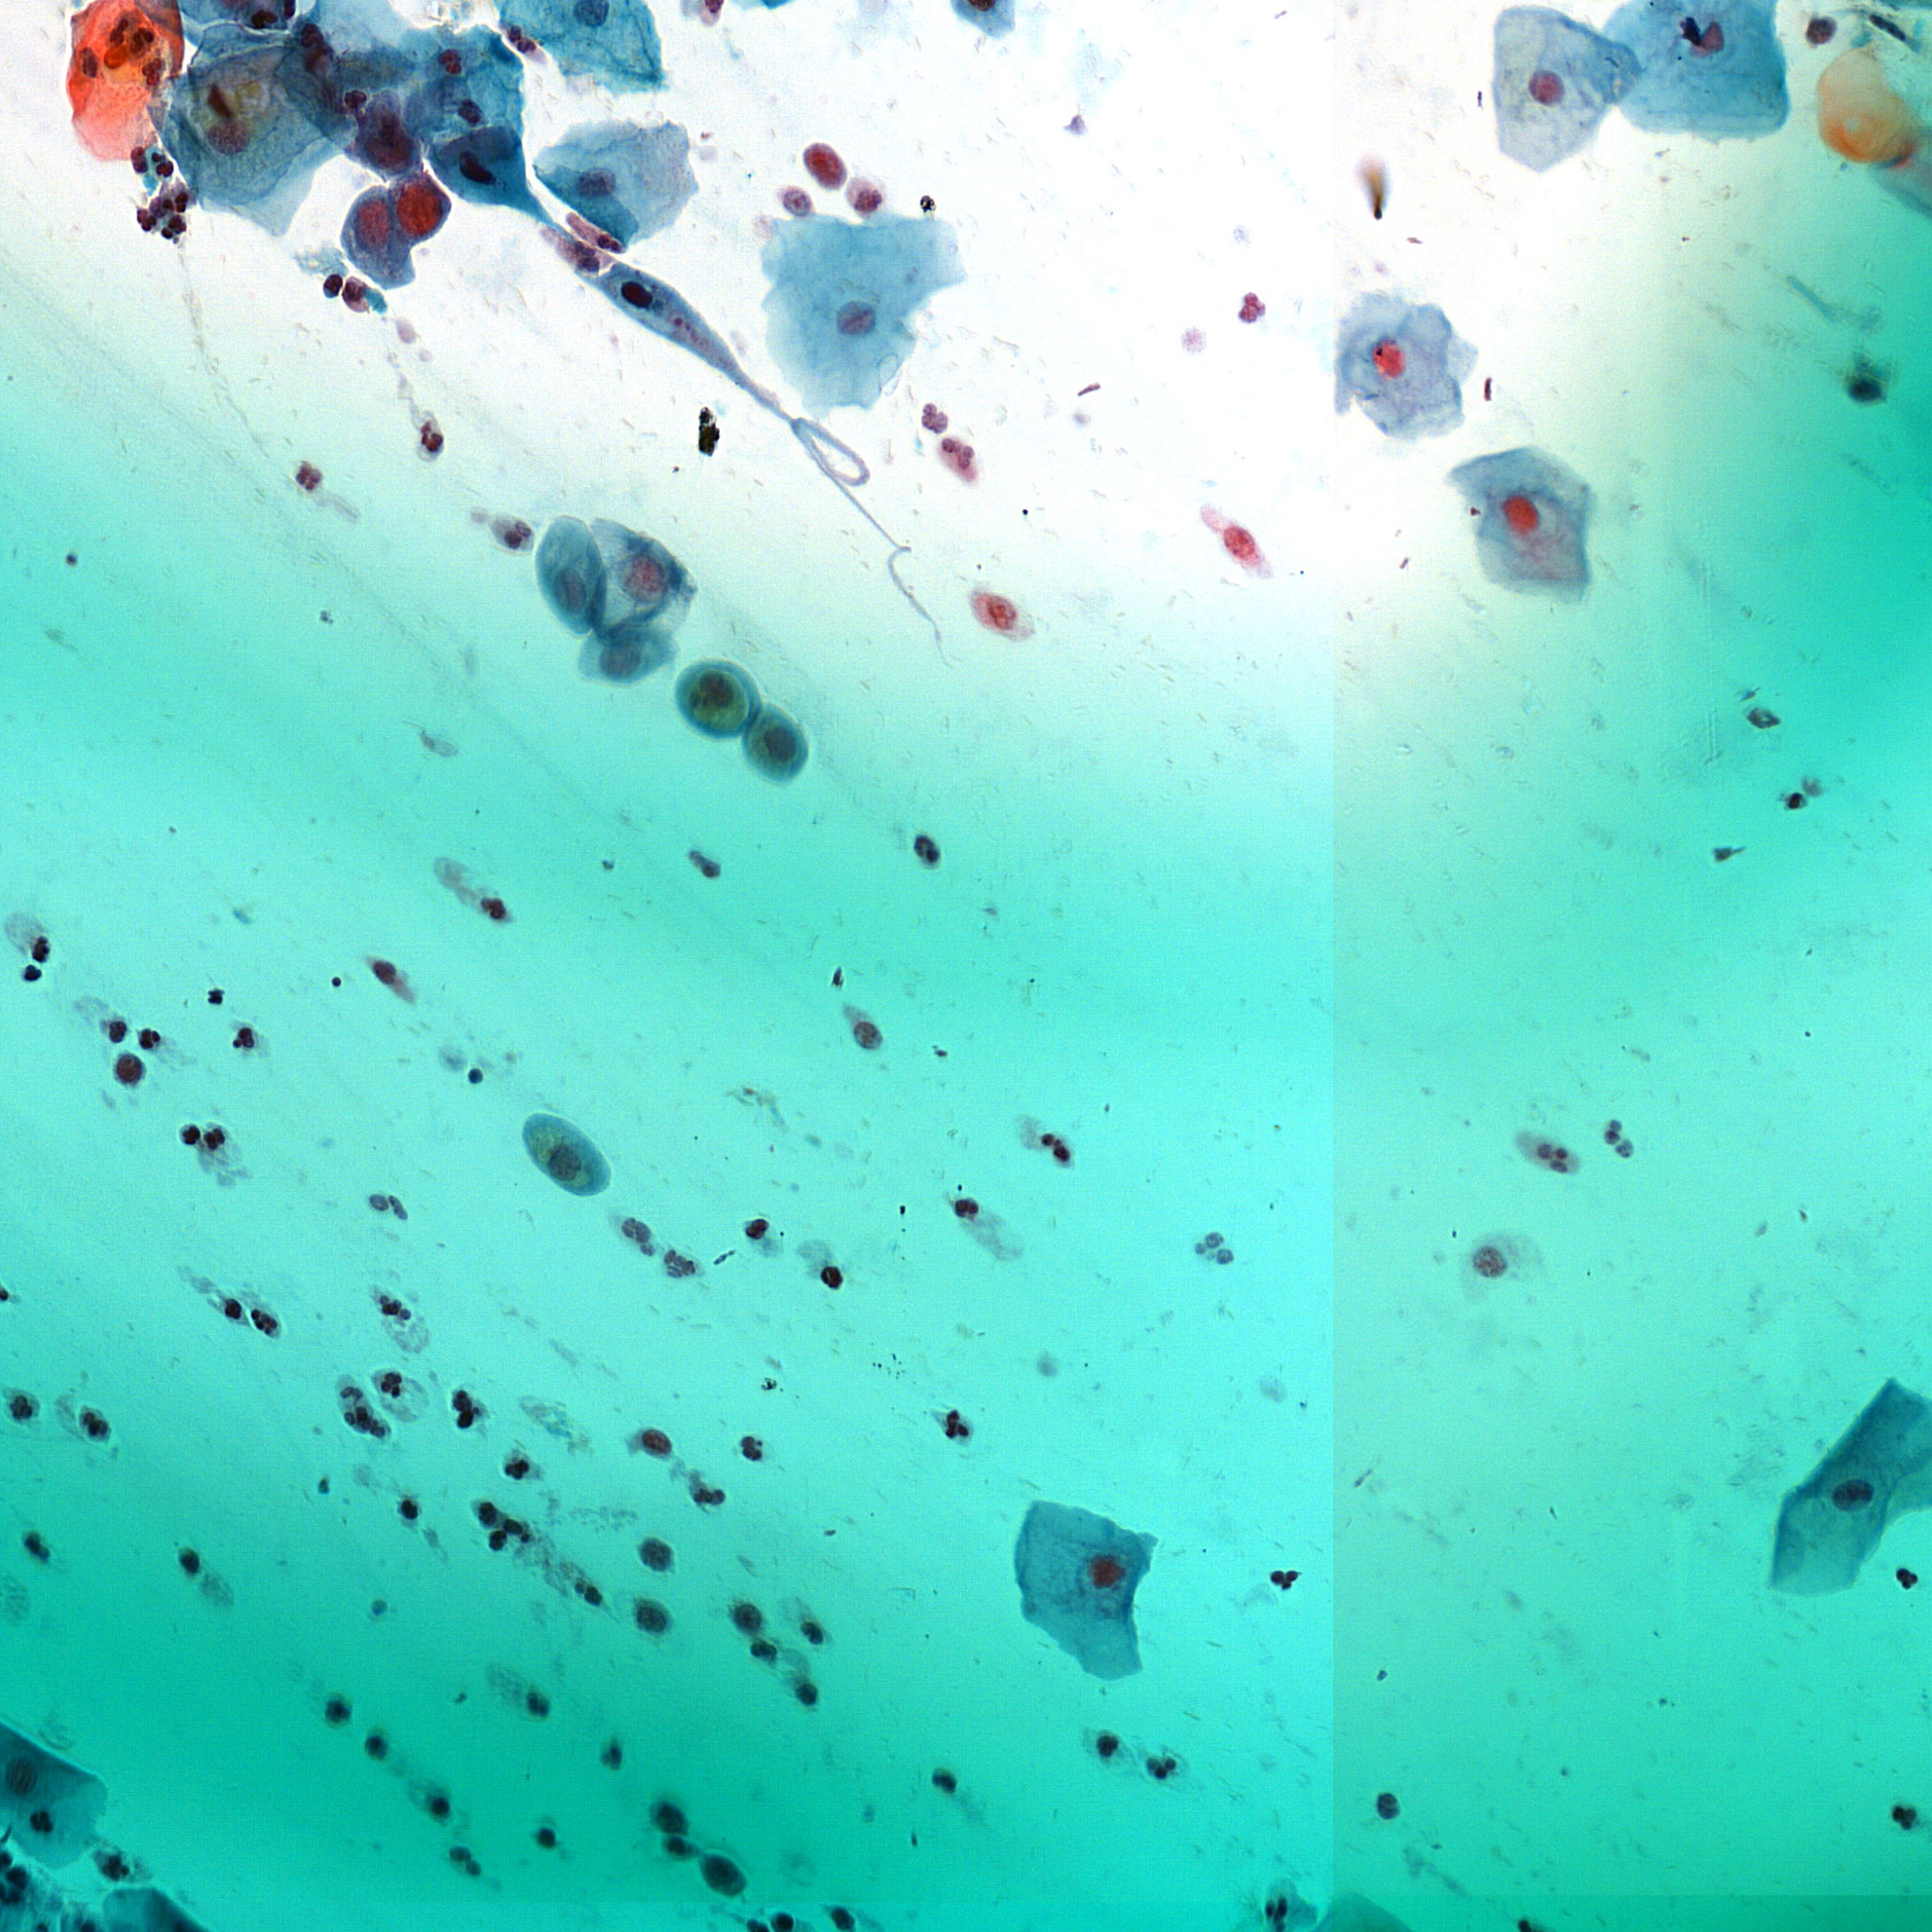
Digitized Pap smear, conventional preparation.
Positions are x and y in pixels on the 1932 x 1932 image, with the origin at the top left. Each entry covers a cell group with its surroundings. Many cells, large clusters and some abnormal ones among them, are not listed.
Negative for intraepithelial lesion or malignancy (NILM): x=855, y=307; x=1401, y=361; x=1524, y=521